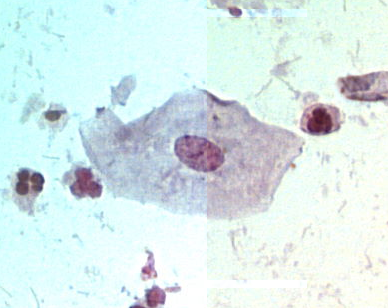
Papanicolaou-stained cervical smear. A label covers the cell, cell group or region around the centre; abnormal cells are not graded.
Negative for intraepithelial lesion or malignancy (NILM).